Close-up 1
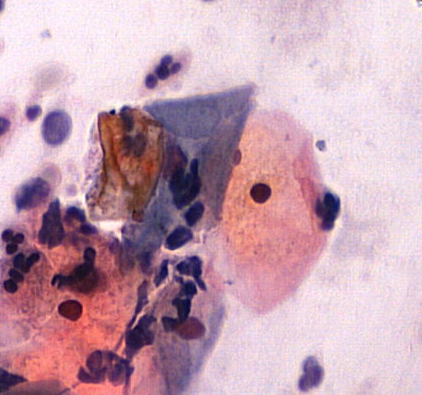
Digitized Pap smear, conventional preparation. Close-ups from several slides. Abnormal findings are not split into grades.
Normal cells (NILM).
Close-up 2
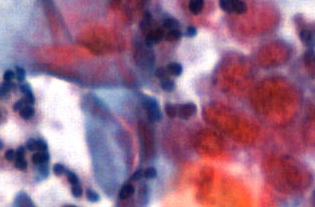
Abnormal cells (epithelial cell abnormality).
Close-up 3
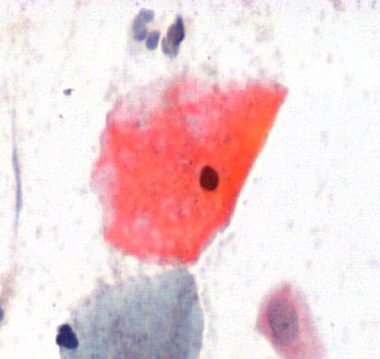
Normal cells (NILM).